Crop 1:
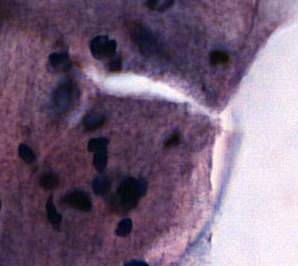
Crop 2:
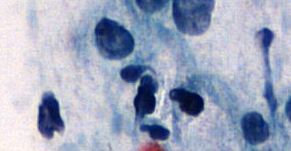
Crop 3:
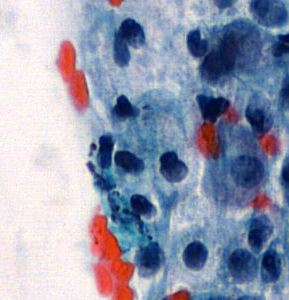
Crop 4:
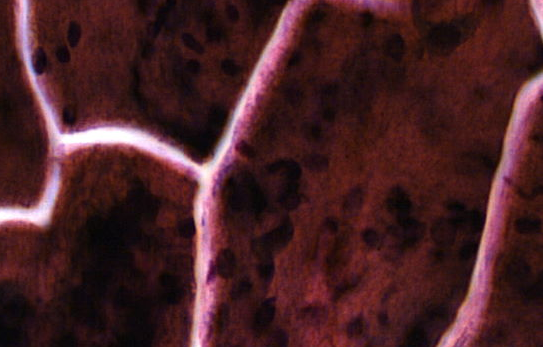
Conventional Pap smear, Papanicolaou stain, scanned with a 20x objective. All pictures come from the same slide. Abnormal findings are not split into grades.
{"crop_1": "not interpretable", "crop_2": "normal cells (NILM)", "crop_3": "normal cells (NILM)", "crop_4": "not interpretable"}